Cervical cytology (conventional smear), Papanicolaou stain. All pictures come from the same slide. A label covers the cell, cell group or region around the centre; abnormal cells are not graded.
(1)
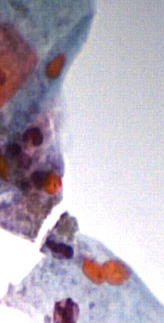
Seen here: normal, NILM.
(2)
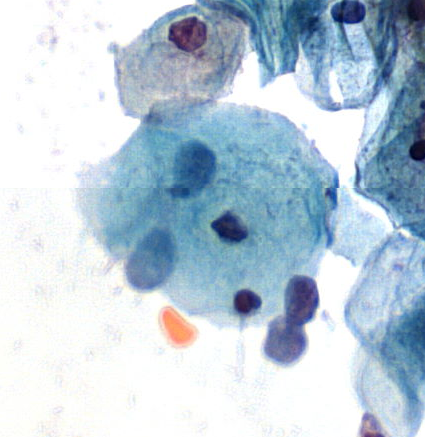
Seen here: normal, NILM.
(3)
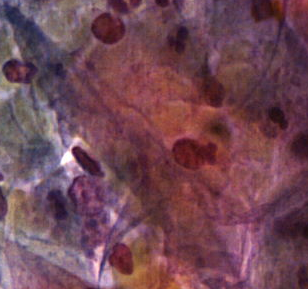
Read as normal, NILM.
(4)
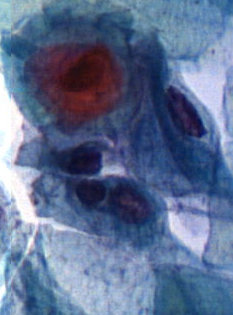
Interpretation: epithelial cell abnormality.